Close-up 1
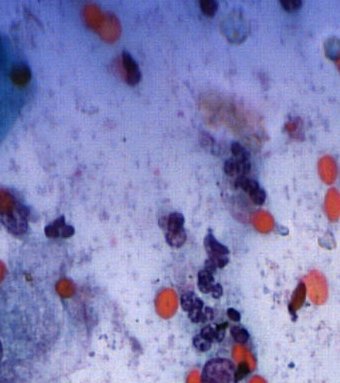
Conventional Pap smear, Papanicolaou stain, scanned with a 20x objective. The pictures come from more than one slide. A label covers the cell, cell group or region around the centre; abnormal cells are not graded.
Screening result: not suitable for evaluation
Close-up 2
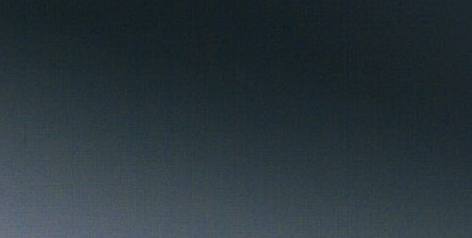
Screening result: not suitable for evaluation